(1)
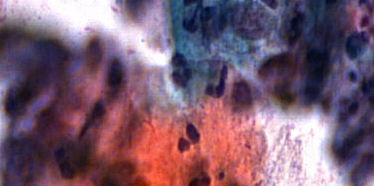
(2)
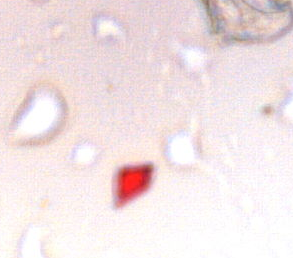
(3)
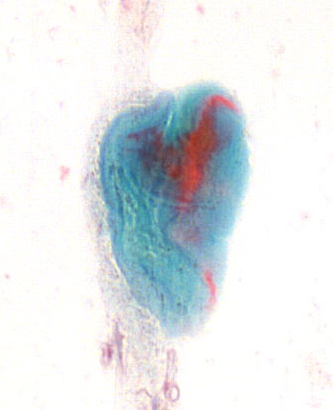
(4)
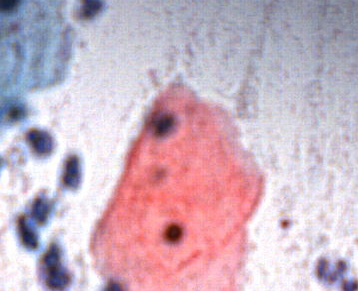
Conventional Pap smear, Papanicolaou stain, scanned with a 20x objective.
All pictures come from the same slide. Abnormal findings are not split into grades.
Image 1: not suitable for evaluation
Image 2: not suitable for evaluation
Image 3: not suitable for evaluation
Image 4: not suitable for evaluation